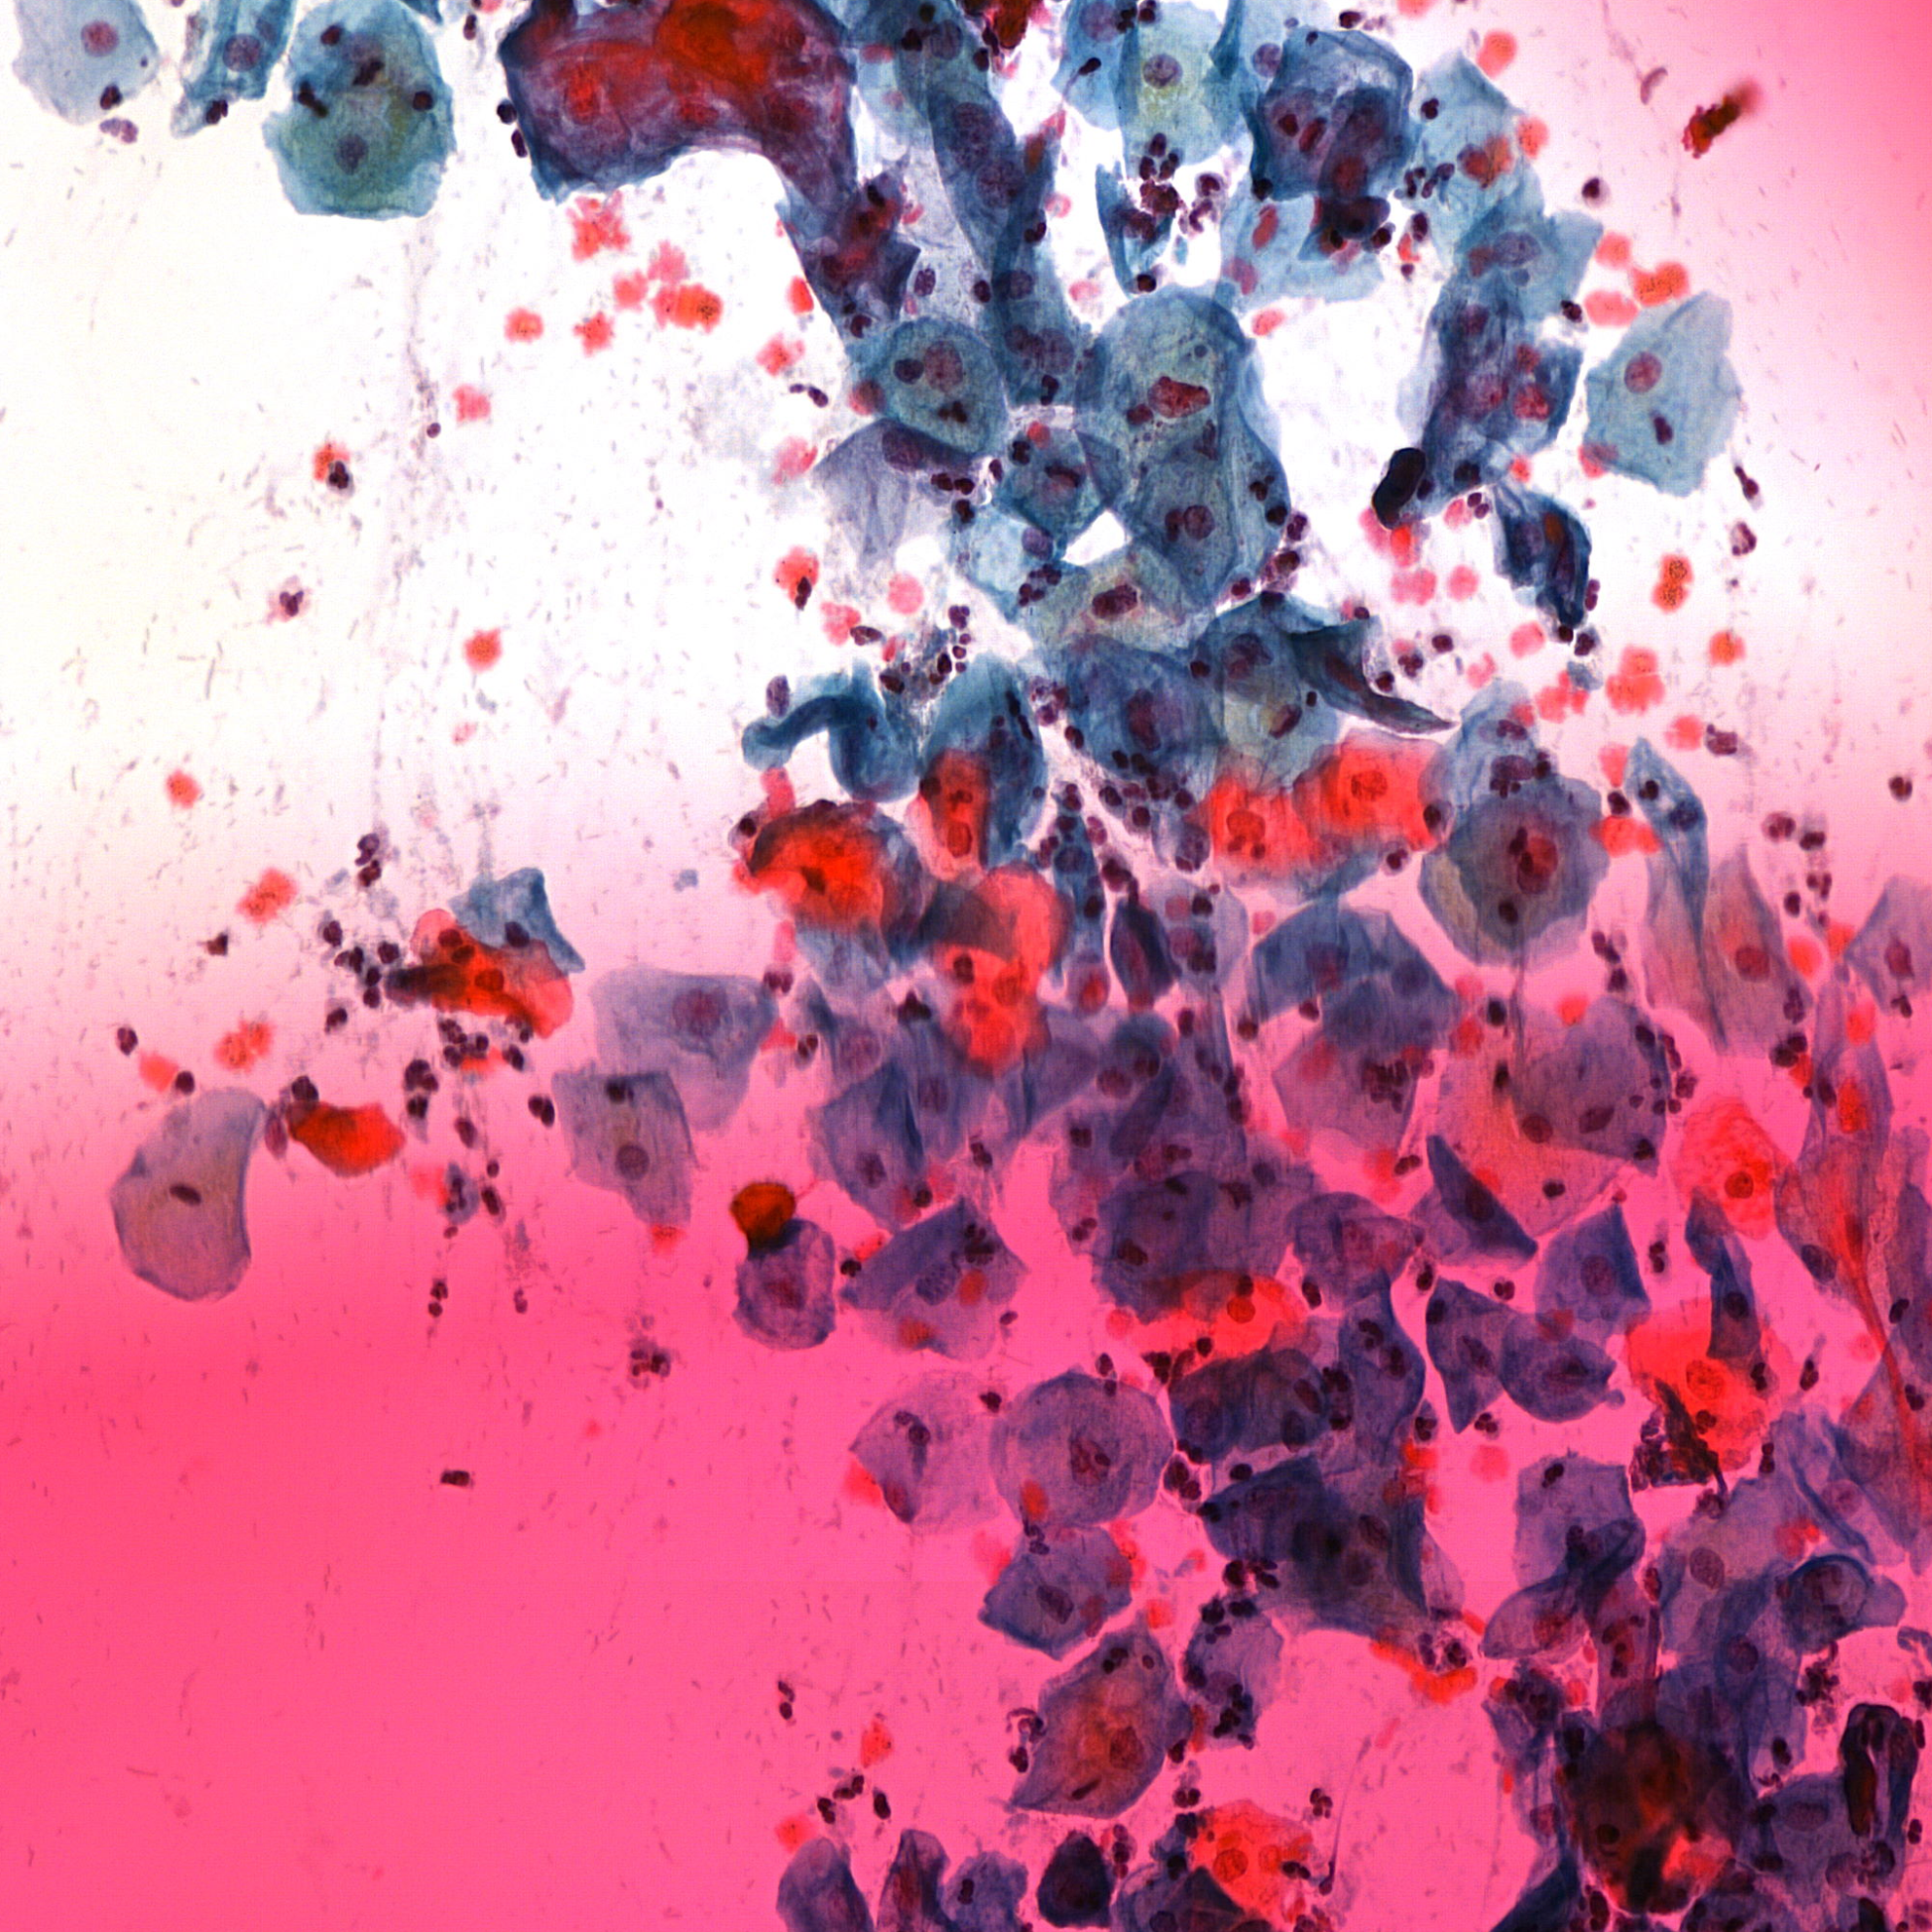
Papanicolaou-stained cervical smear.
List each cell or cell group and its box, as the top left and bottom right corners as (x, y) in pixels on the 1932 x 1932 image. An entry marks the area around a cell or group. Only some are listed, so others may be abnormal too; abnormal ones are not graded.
1. Negative for intraepithelial lesion or malignancy (NILM): (1223, 543), (1445, 780)